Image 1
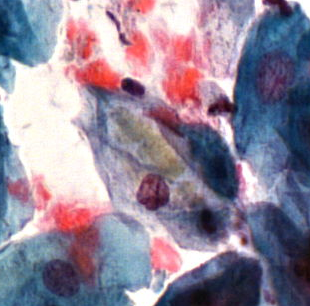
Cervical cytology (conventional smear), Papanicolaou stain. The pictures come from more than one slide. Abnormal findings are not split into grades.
Classified as normal cells (NILM).
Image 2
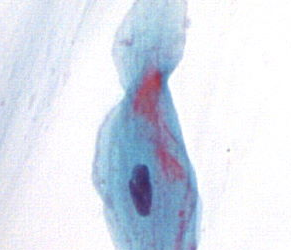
Interpretation: normal cells (NILM).
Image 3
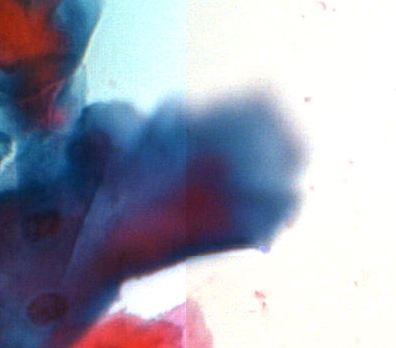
Seen here: unsuitable for assessment.